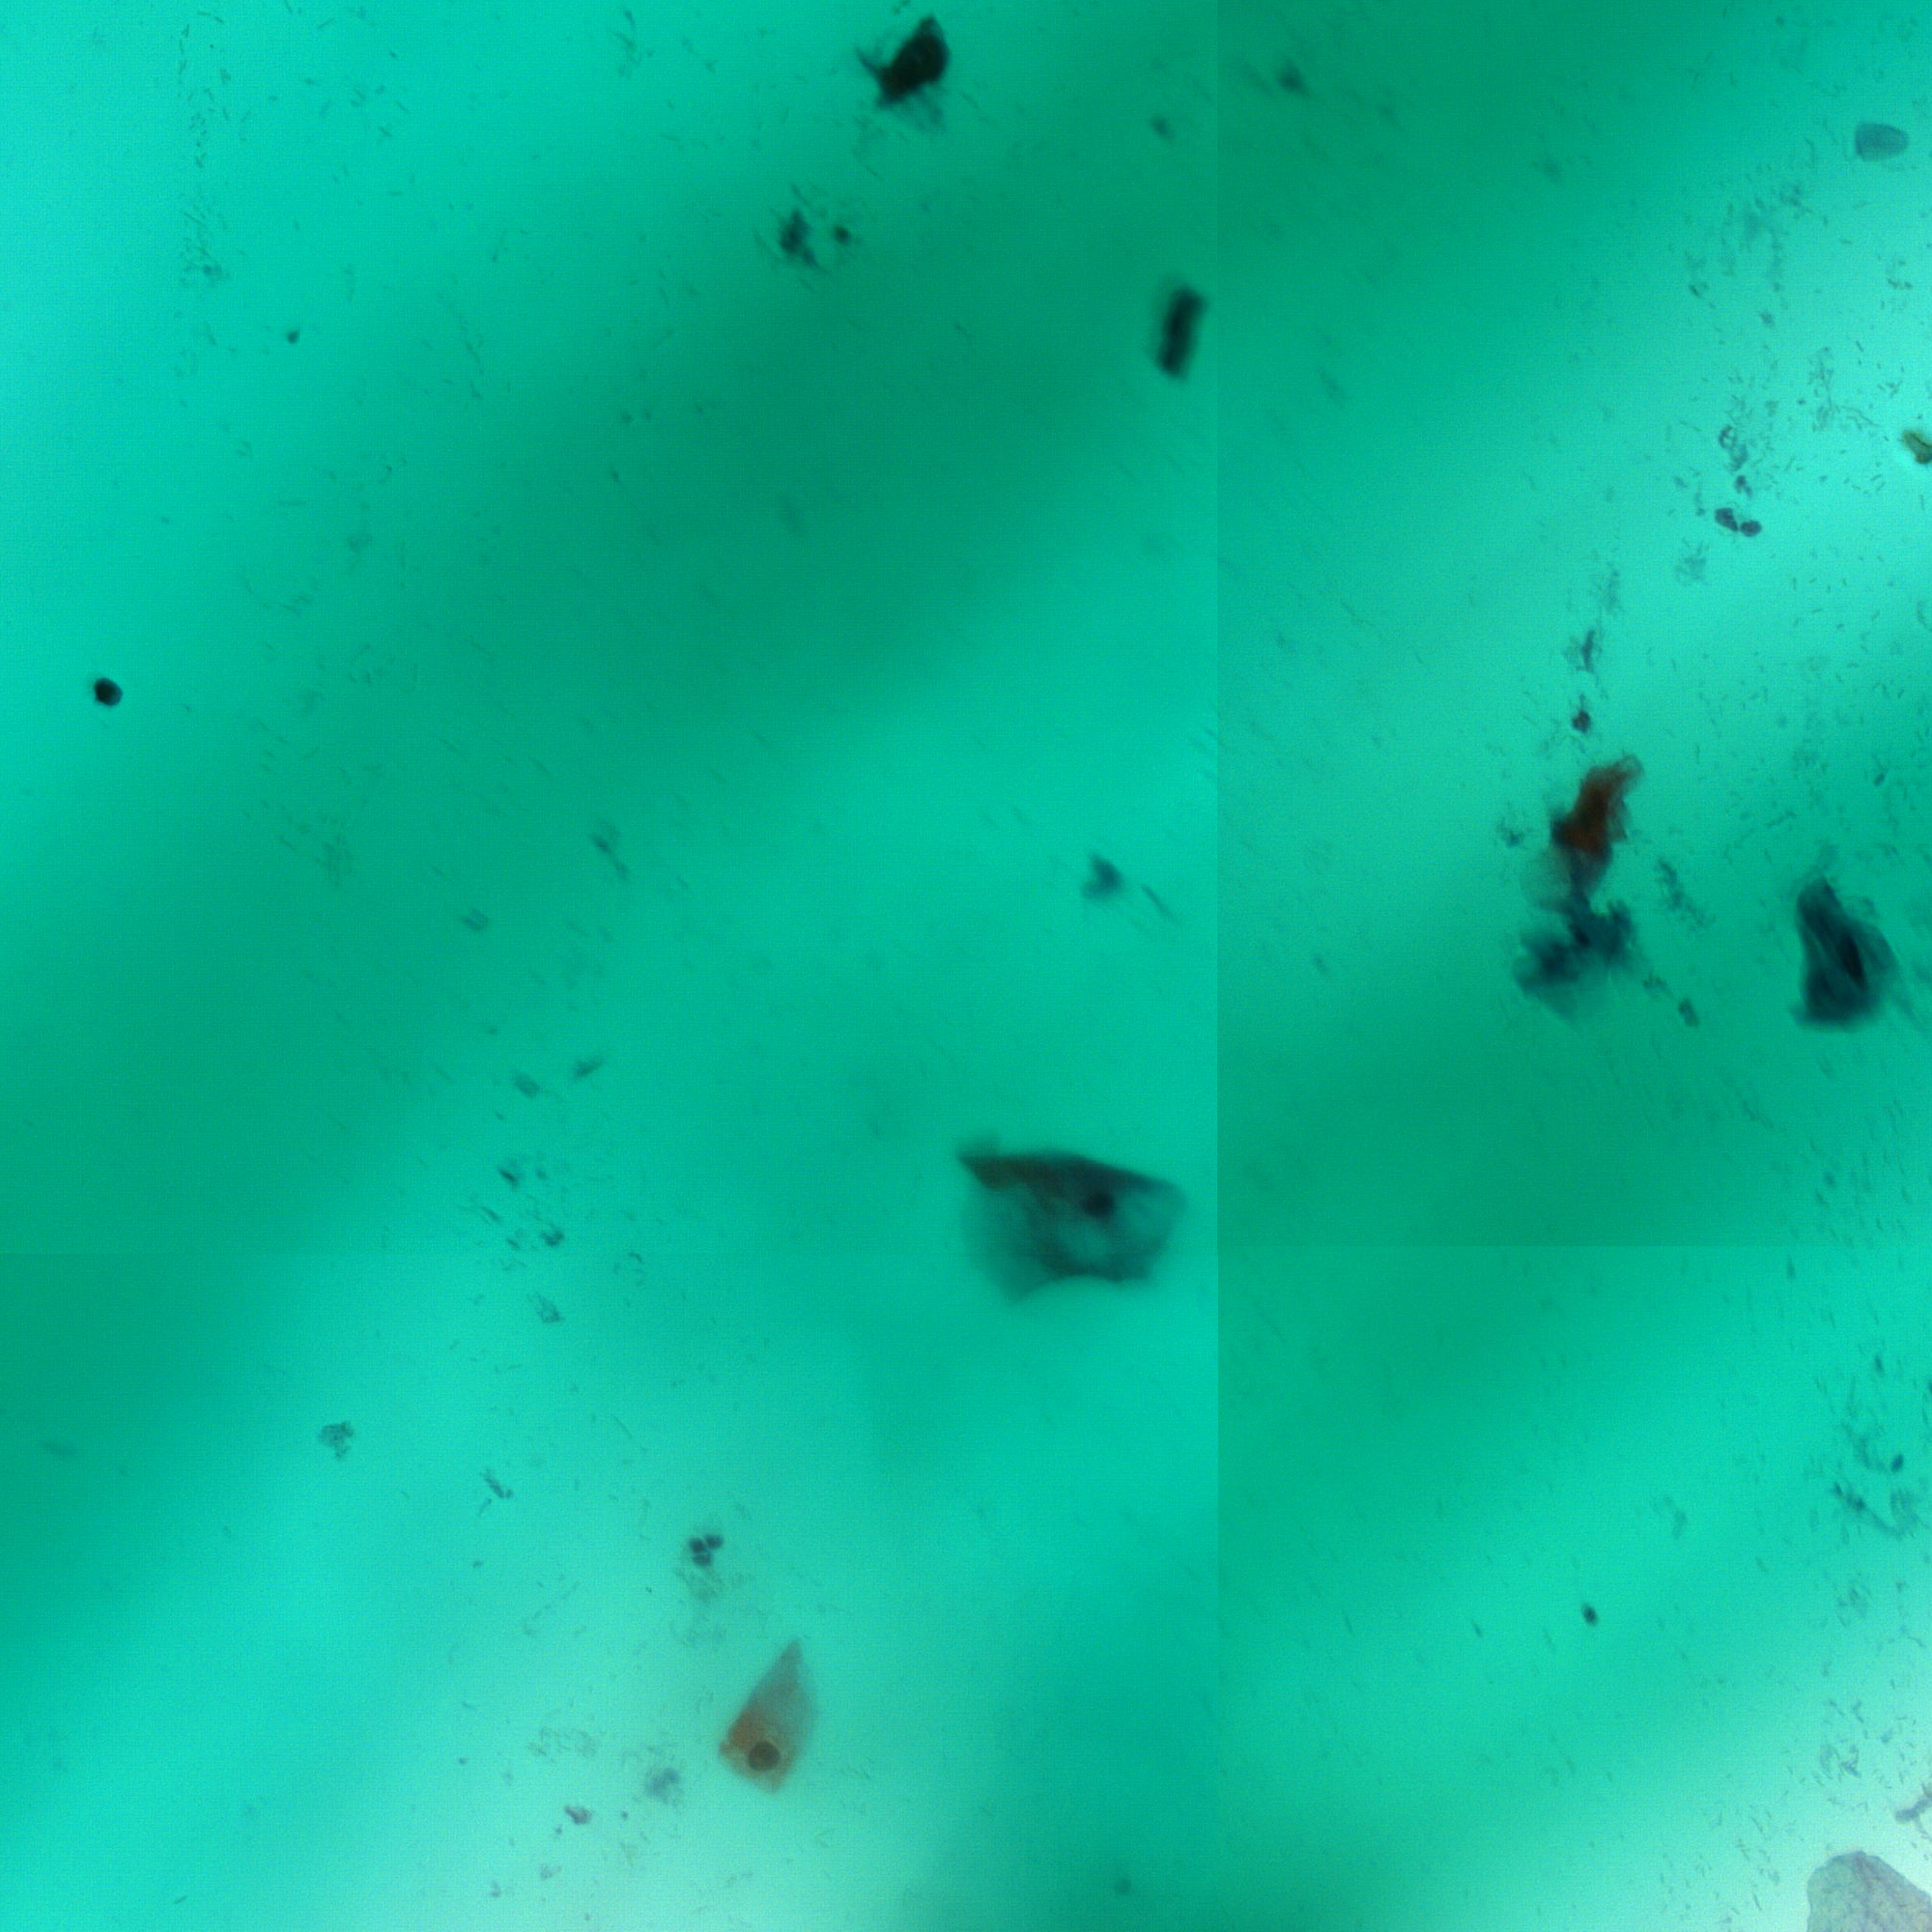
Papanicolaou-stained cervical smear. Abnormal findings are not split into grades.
Unsuitable for assessment.